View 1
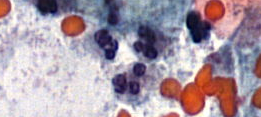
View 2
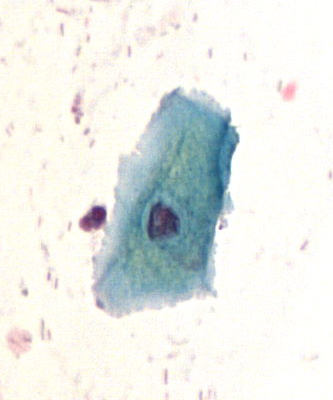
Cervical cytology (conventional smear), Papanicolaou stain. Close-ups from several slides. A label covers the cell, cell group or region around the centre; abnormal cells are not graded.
View 1: not suitable for evaluation
View 2: negative for intraepithelial lesion or malignancy (NILM)